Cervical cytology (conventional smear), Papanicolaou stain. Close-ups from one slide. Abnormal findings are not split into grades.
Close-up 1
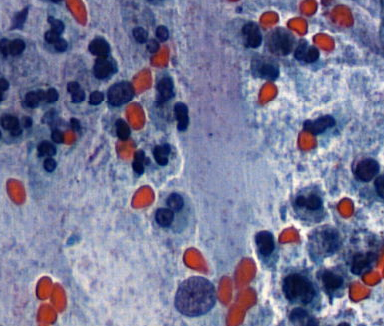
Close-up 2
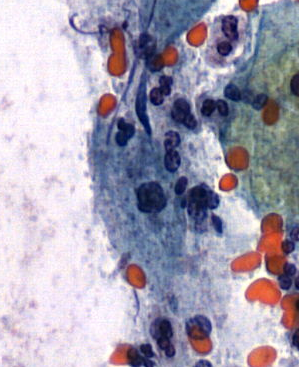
Close-up 1: unsuitable for assessment
Close-up 2: normal, NILM